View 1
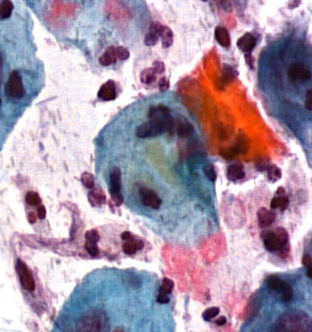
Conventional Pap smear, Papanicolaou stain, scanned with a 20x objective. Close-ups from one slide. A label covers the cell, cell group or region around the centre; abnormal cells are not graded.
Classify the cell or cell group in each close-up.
Read as no epithelial abnormality (NILM).
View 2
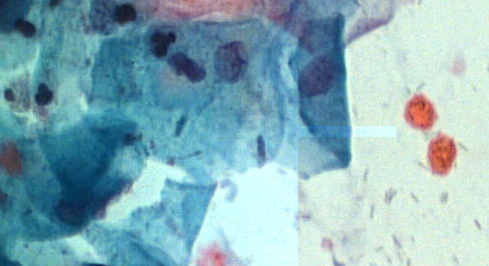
Classified as no epithelial abnormality (NILM).
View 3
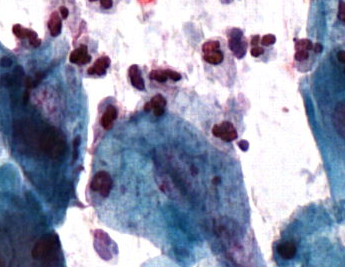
Seen here: epithelial cell abnormality.
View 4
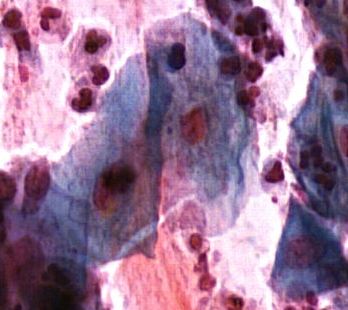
Interpretation: no epithelial abnormality (NILM).
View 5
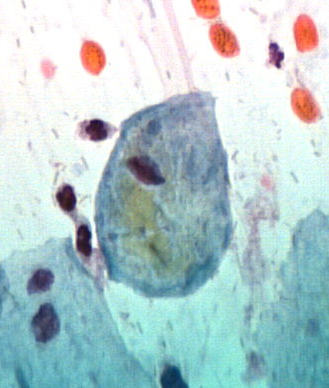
Classified as no epithelial abnormality (NILM).
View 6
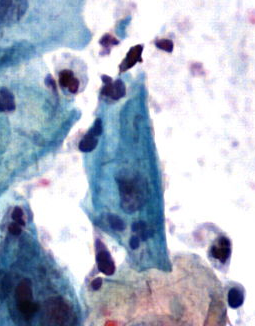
Interpretation: no epithelial abnormality (NILM).